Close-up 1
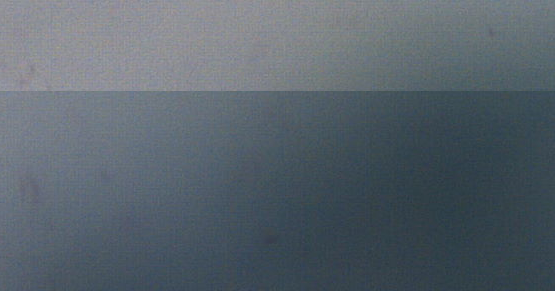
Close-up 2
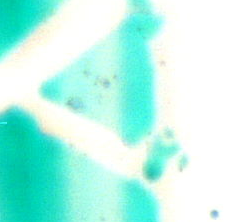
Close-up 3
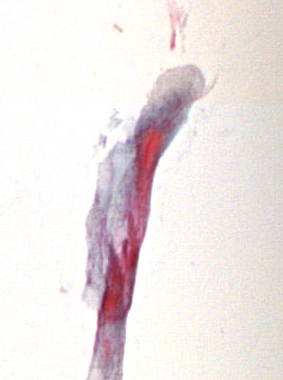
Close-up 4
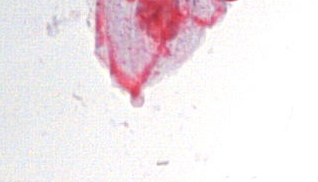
Papanicolaou-stained cervical smear.
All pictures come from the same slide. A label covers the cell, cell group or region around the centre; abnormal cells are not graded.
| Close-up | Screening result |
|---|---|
| 1 | not interpretable |
| 2 | not interpretable |
| 3 | not interpretable |
| 4 | abnormal epithelial cells |